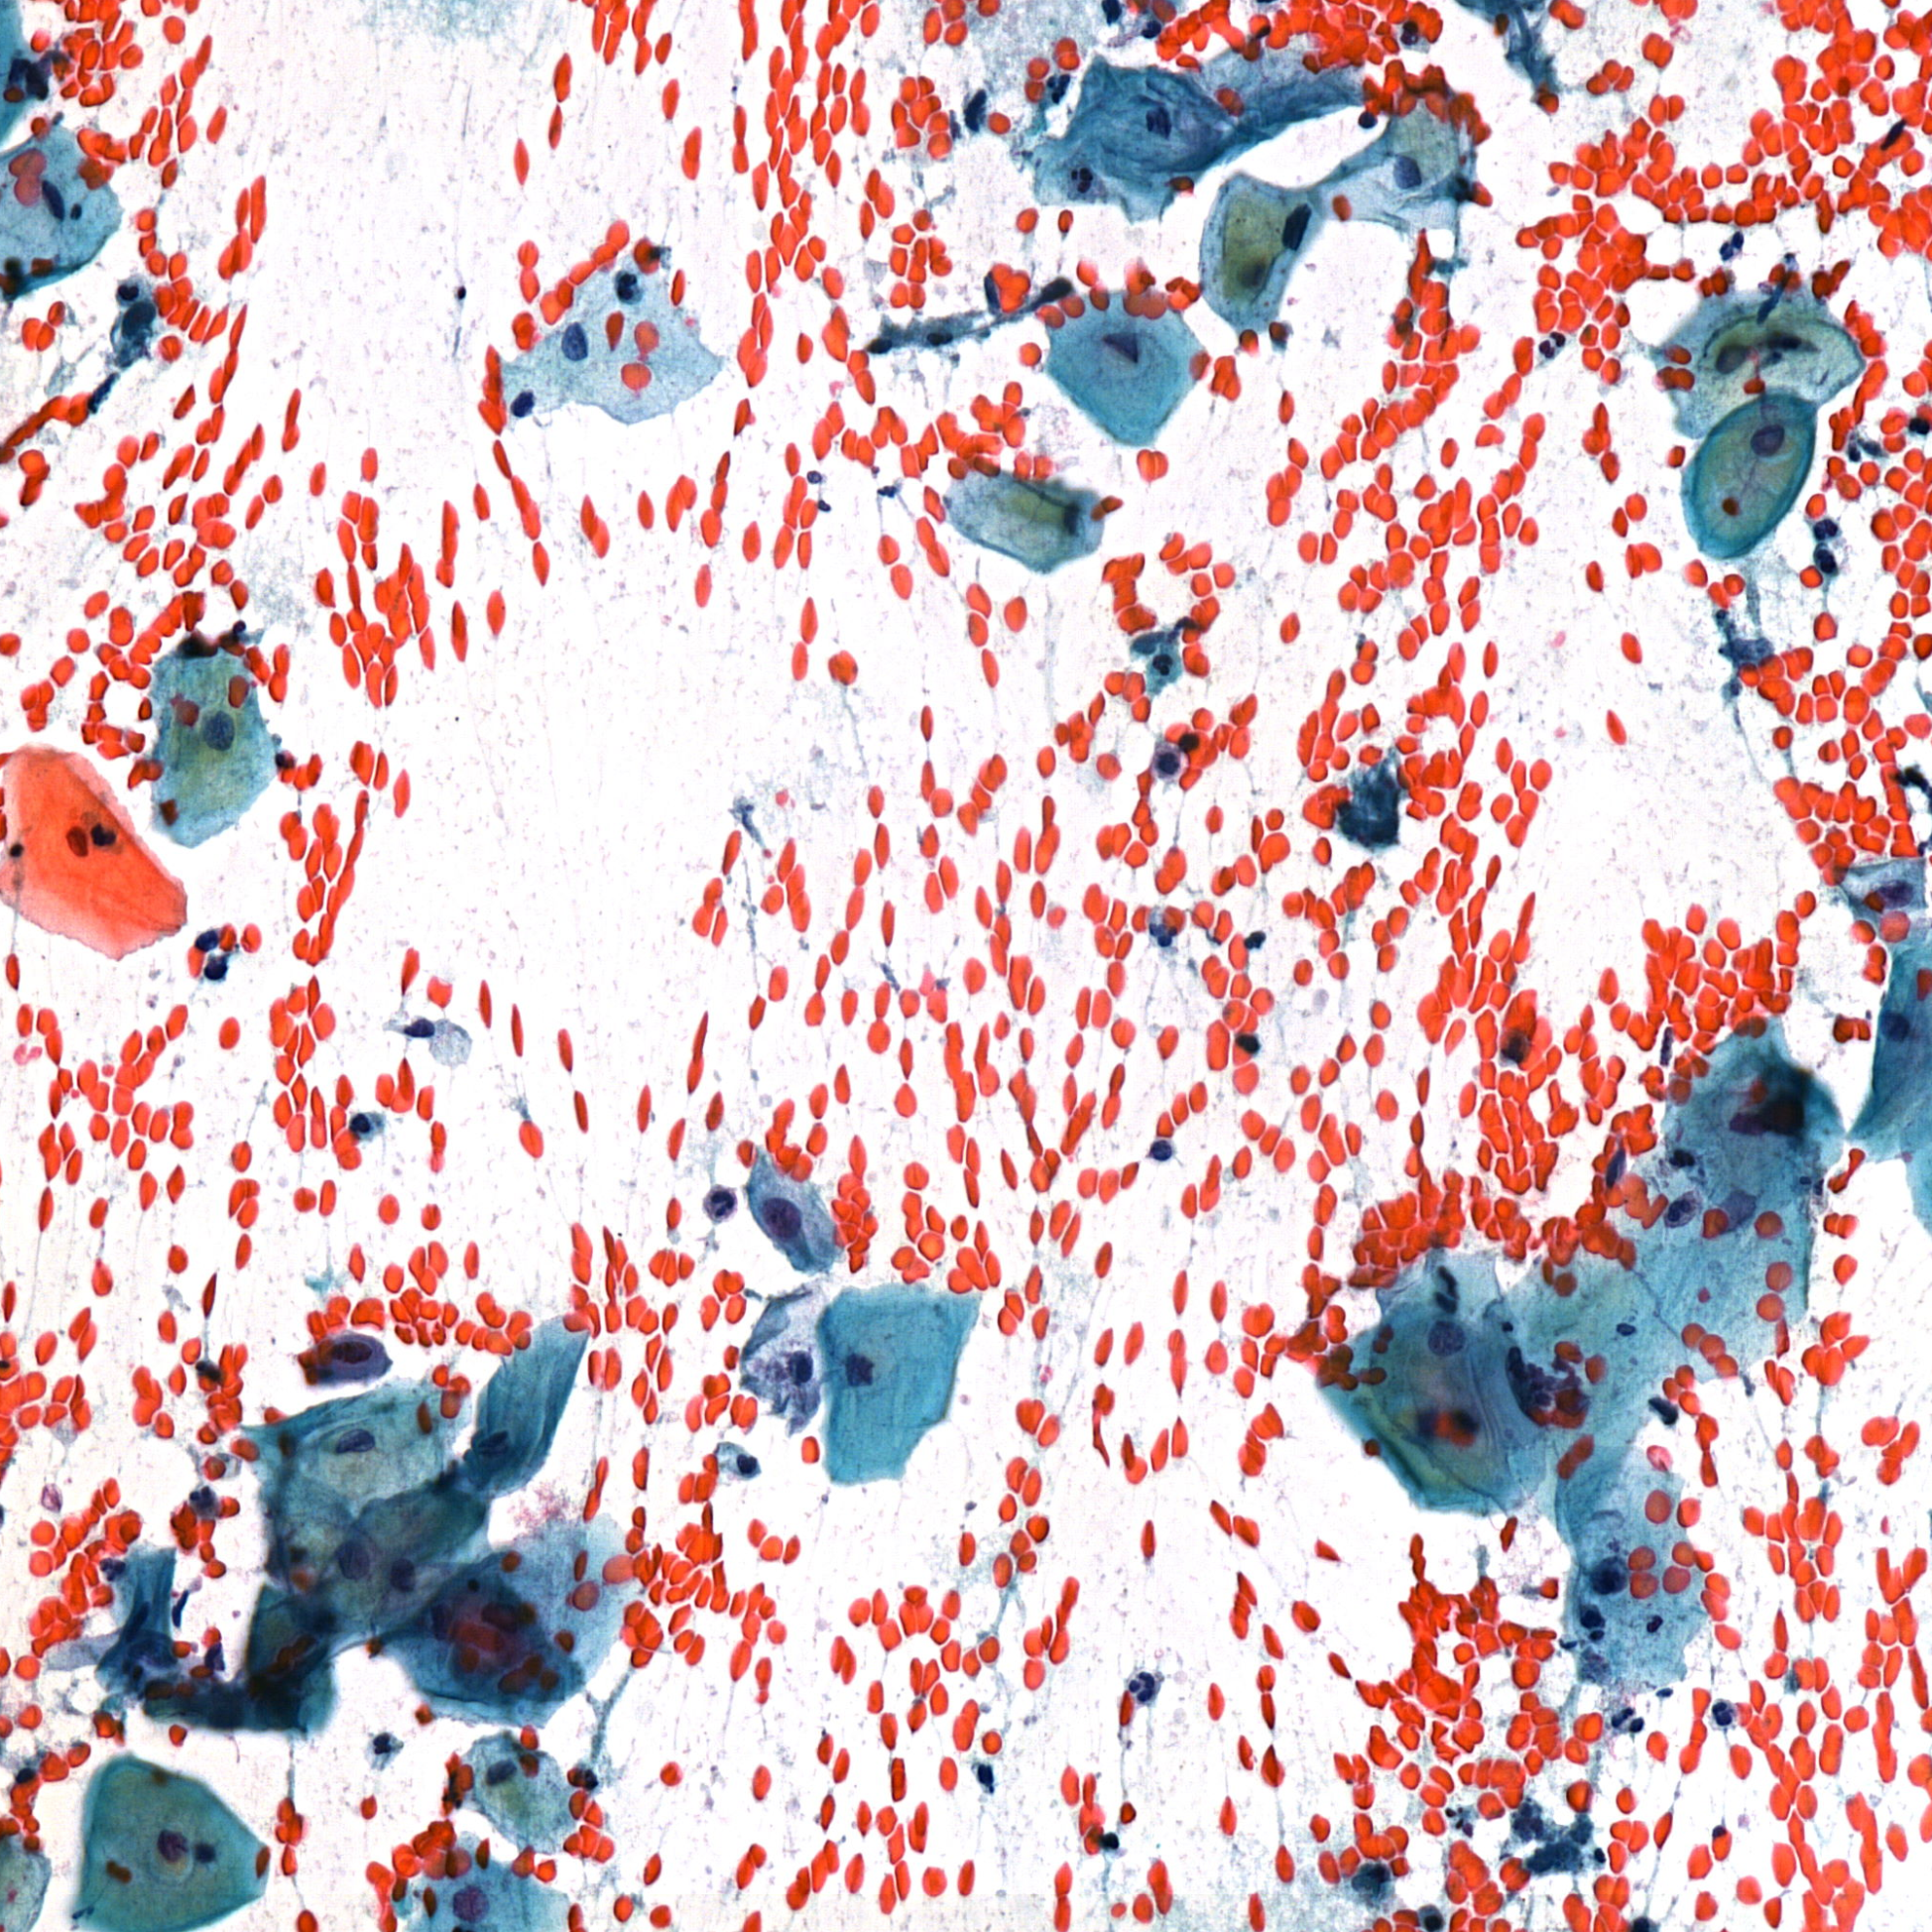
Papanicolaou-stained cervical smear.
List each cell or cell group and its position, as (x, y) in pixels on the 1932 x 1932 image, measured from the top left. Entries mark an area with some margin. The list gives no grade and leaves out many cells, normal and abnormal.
No epithelial abnormality (NILM): (21, 185); (599, 368); (1115, 369); (1025, 514); (212, 740); (116, 854); (1903, 1079); (857, 1384); (532, 1826); (174, 1834); (494, 1904)